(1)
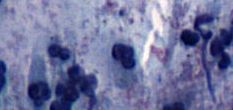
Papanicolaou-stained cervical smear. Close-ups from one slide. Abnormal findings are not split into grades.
Interpretation: not interpretable.
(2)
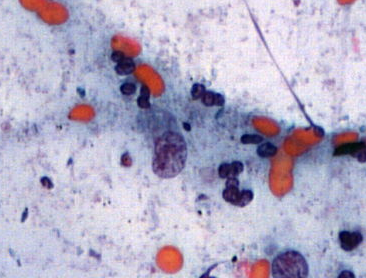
Read as not interpretable.
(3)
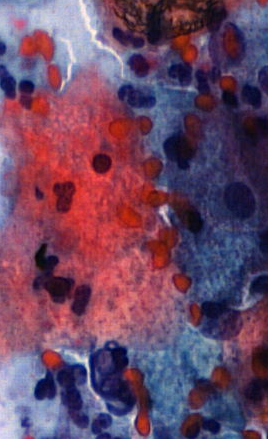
Negative for intraepithelial lesion or malignancy (NILM).